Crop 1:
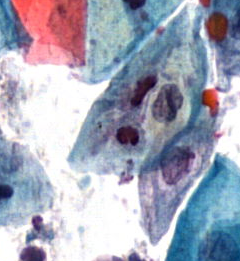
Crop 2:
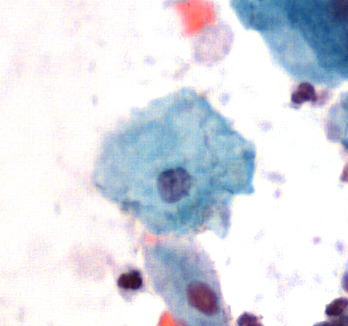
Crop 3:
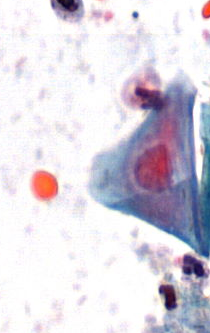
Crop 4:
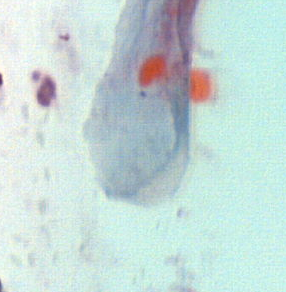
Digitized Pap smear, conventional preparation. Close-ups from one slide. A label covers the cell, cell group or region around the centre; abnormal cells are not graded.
Crop 1: abnormal cells (epithelial cell abnormality)
Crop 2: normal, NILM
Crop 3: abnormal cells (epithelial cell abnormality)
Crop 4: normal, NILM